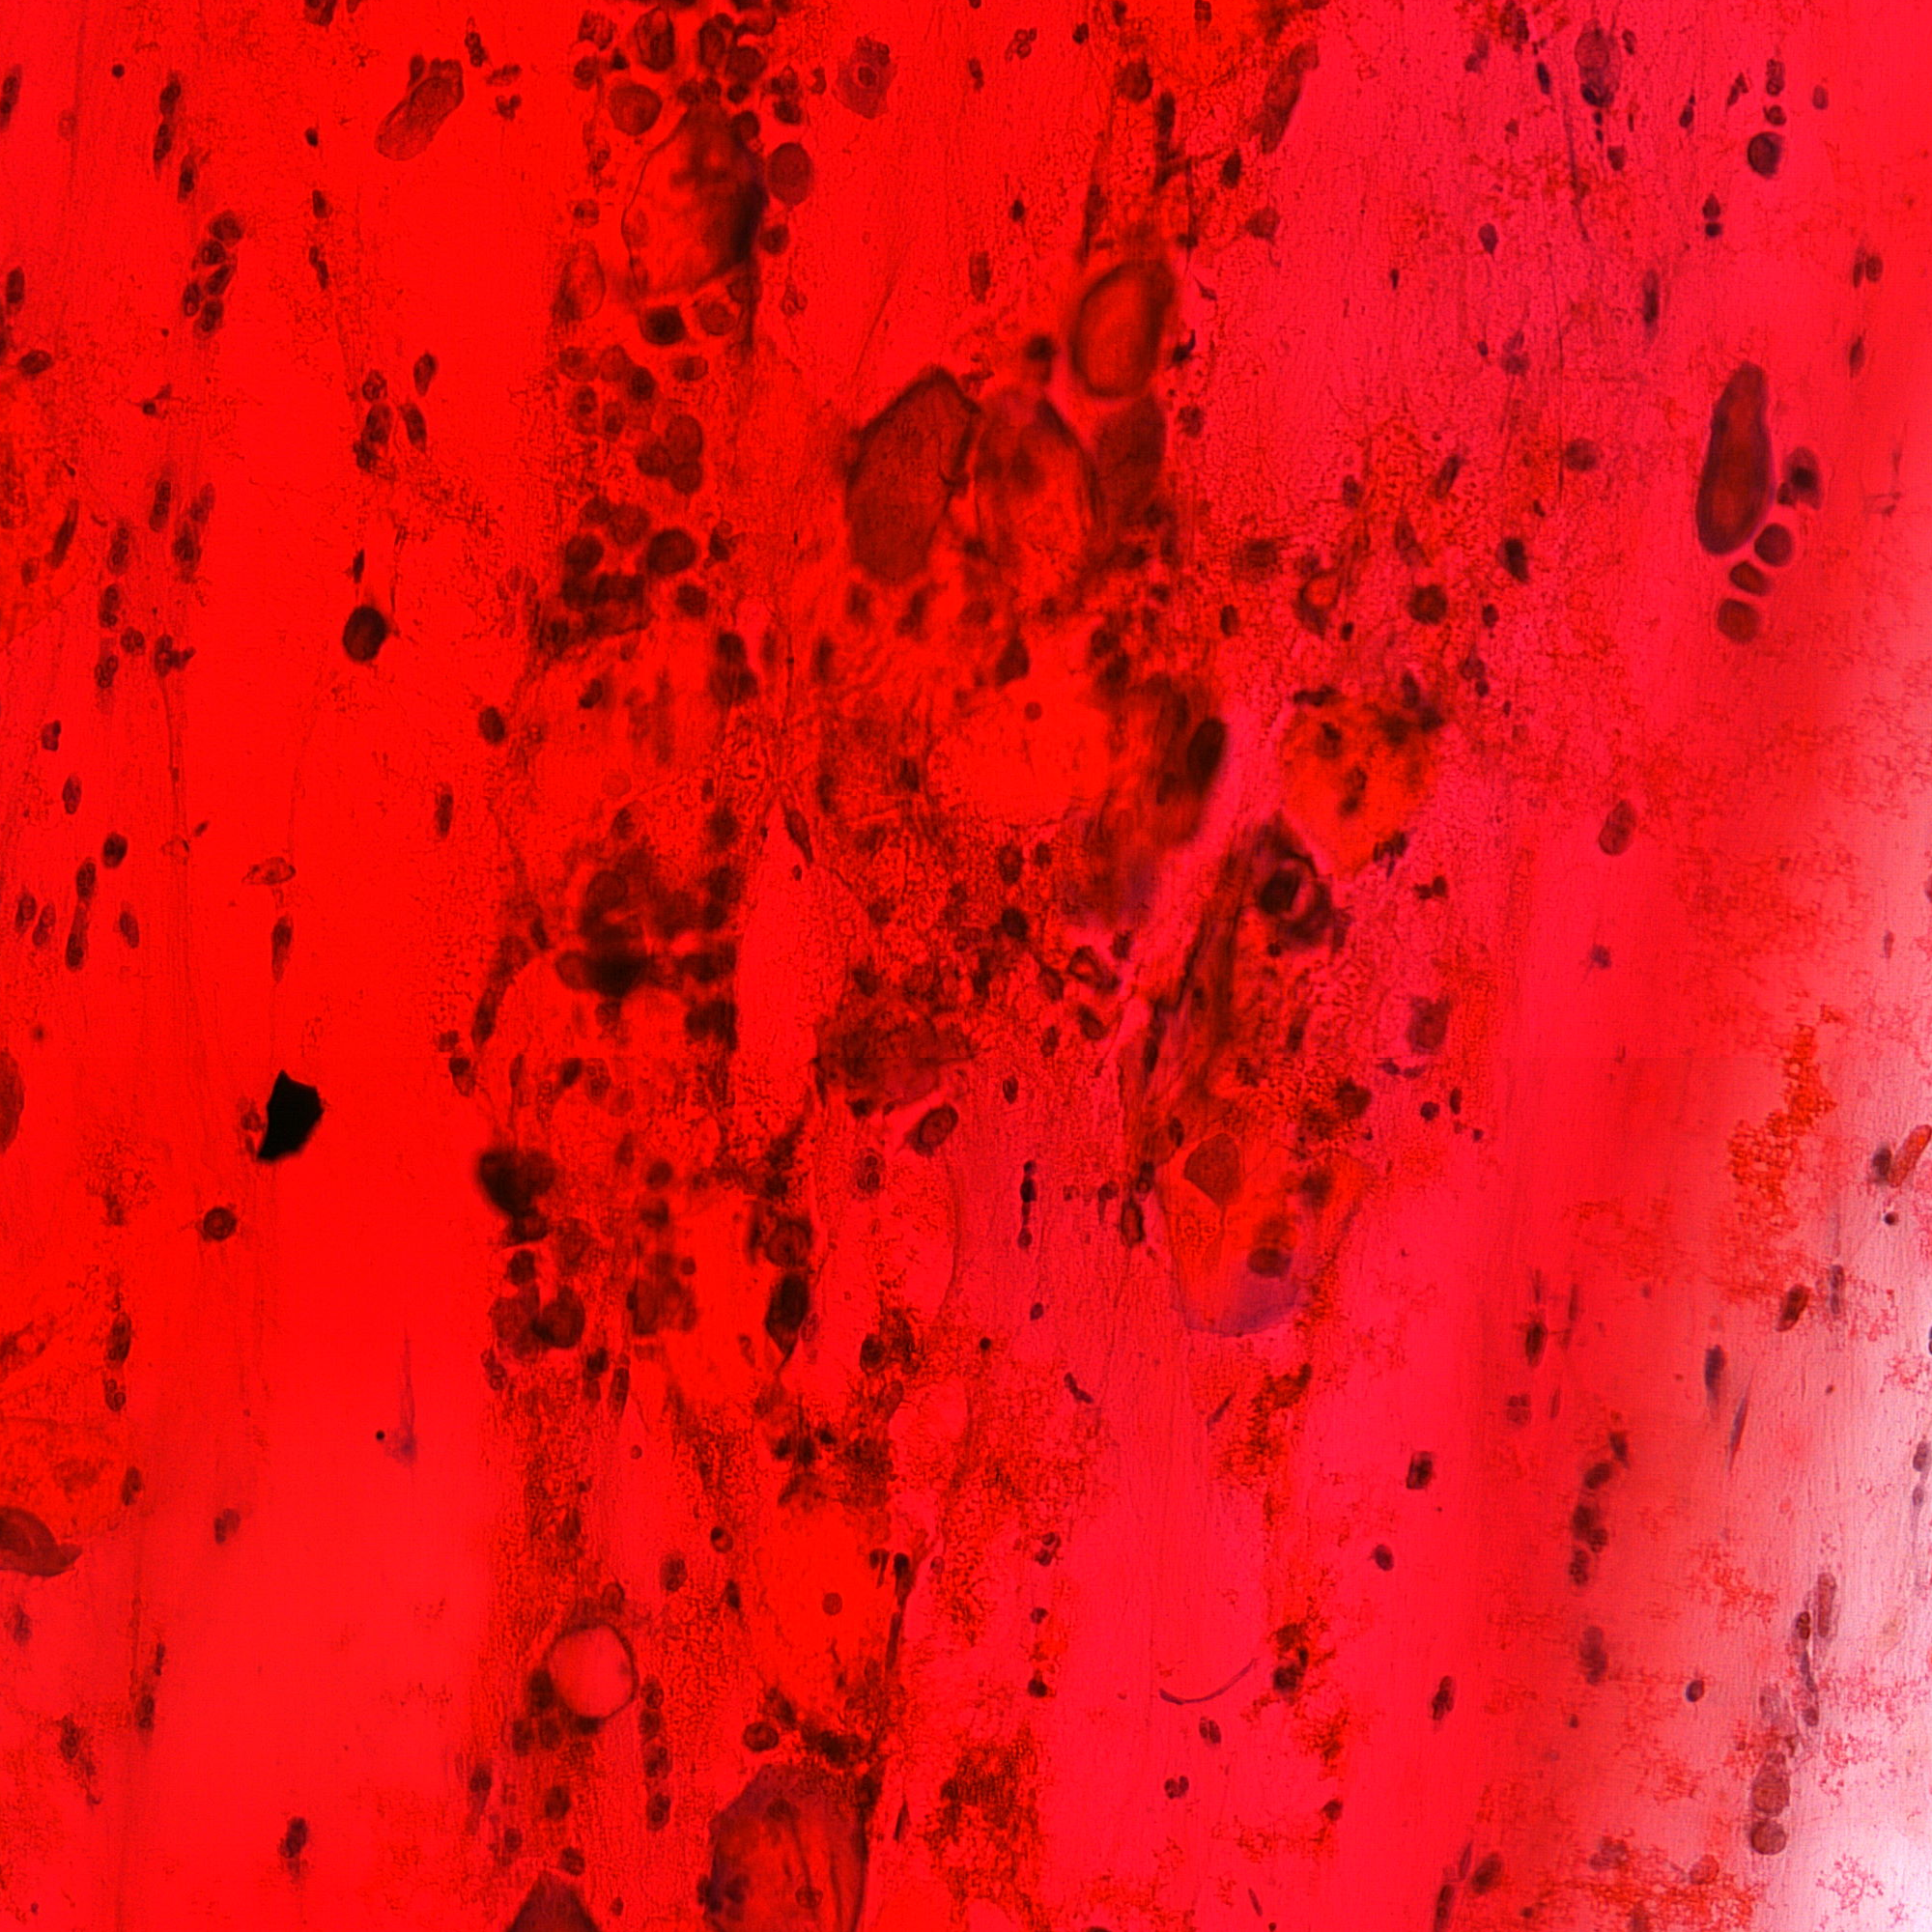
Cervical cytology (conventional smear), Papanicolaou stain.
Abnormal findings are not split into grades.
Screening result: not interpretable